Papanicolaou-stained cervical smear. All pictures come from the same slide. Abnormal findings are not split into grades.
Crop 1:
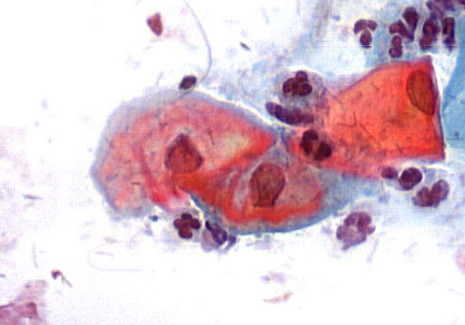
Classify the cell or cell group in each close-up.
Interpretation: no epithelial abnormality (NILM).
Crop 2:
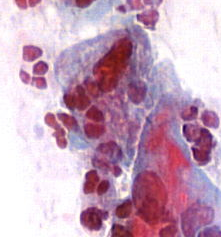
Classified as no epithelial abnormality (NILM).
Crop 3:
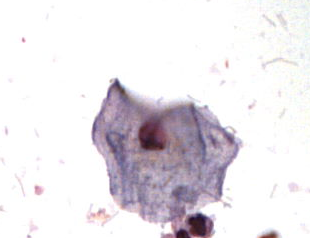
No epithelial abnormality (NILM).
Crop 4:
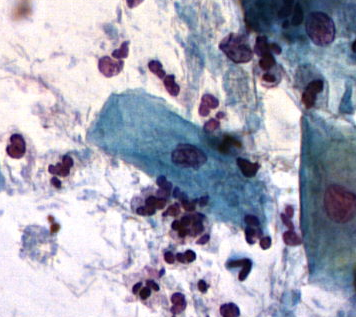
No epithelial abnormality (NILM).